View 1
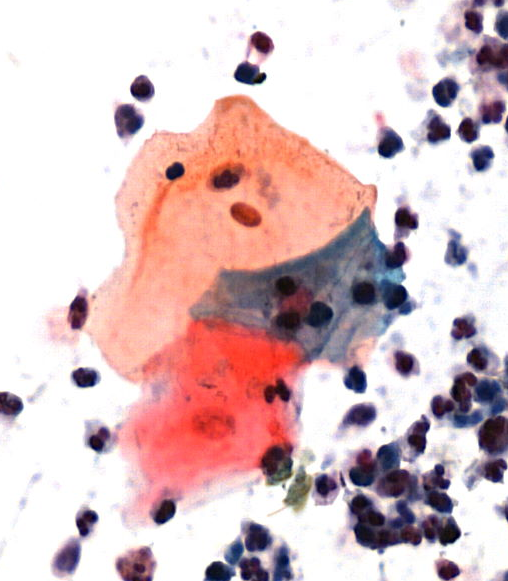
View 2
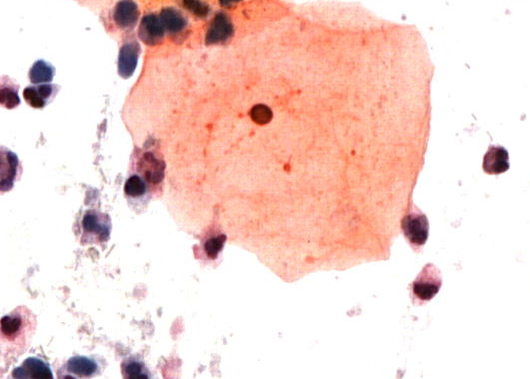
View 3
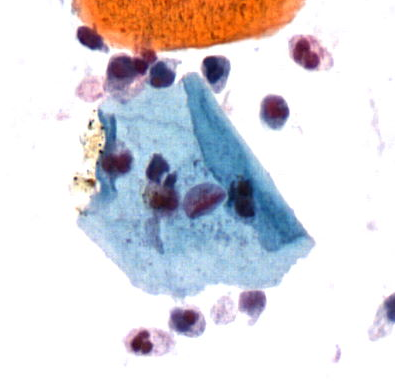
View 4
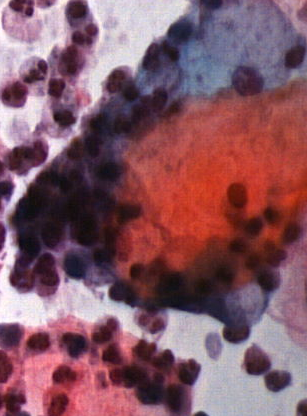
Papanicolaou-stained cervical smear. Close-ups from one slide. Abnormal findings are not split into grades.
View 1: normal cells (NILM)
View 2: normal cells (NILM)
View 3: epithelial cell abnormality
View 4: normal cells (NILM)